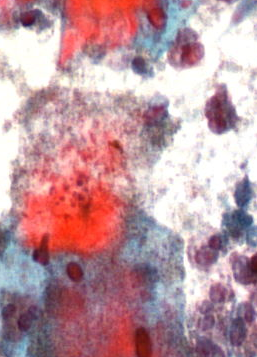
Papanicolaou-stained cervical smear.
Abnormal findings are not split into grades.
Normal, NILM.